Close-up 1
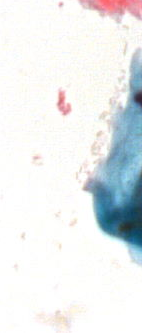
Conventional Pap smear, Papanicolaou stain, scanned with a 20x objective.
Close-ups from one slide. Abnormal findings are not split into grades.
Not interpretable.
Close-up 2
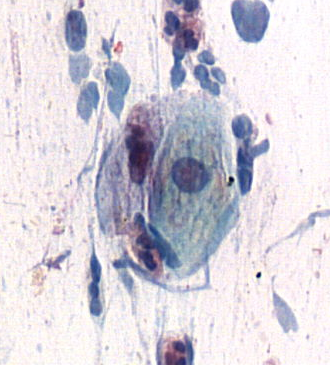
No epithelial abnormality (NILM).